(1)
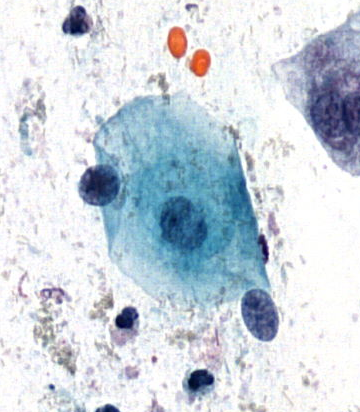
Cervical cytology (conventional smear), Papanicolaou stain.
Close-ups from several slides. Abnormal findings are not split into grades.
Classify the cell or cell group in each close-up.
Classified as epithelial cell abnormality.
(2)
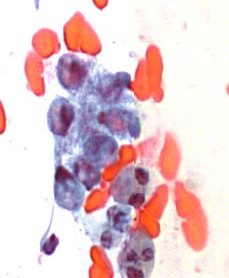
Seen here: not interpretable.
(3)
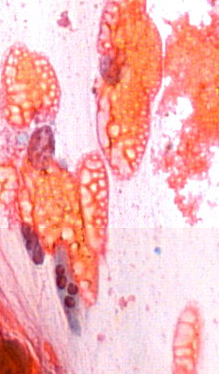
Classified as not interpretable.
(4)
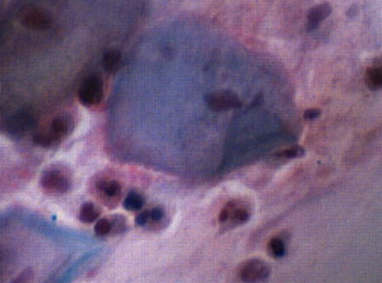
Read as normal, NILM.
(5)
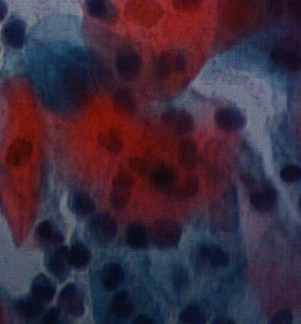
Seen here: normal, NILM.